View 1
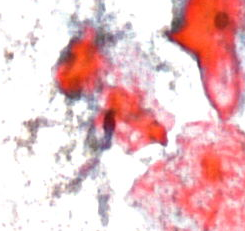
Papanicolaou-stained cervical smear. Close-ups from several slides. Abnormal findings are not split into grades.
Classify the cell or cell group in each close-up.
Seen here: not suitable for evaluation.
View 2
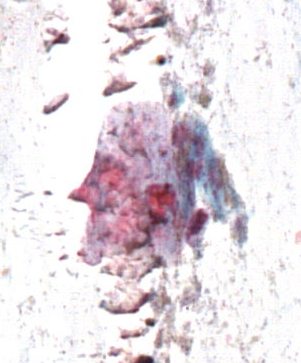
Not suitable for evaluation.
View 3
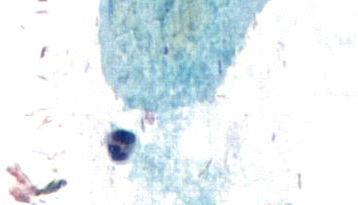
Classified as not suitable for evaluation.
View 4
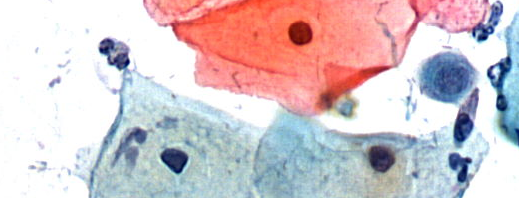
Interpretation: no epithelial abnormality (NILM).
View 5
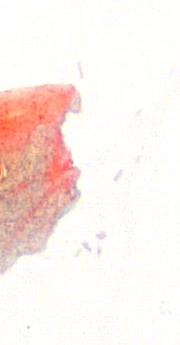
Classified as not suitable for evaluation.
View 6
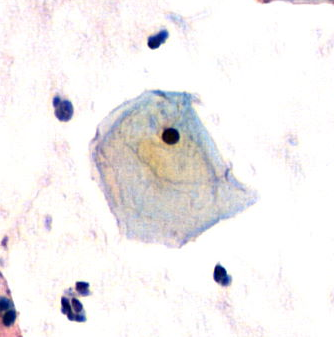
Interpretation: no epithelial abnormality (NILM).